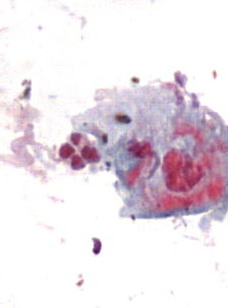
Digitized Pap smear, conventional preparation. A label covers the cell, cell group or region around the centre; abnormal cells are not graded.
Screening result: unsuitable for assessment